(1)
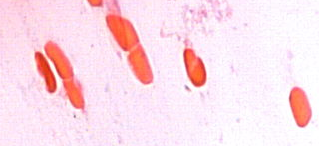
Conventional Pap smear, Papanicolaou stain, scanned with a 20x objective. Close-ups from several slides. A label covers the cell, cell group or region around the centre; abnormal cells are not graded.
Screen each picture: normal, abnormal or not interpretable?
Classified as not interpretable.
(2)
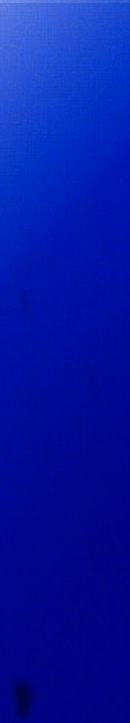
Classified as not interpretable.
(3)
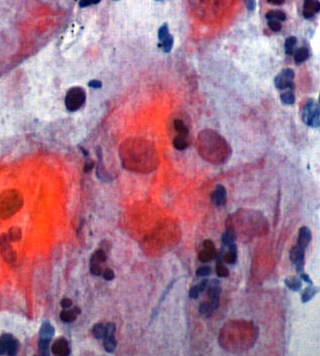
Abnormal epithelial cells.